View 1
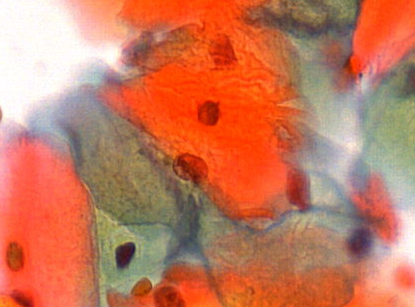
Papanicolaou-stained cervical smear.
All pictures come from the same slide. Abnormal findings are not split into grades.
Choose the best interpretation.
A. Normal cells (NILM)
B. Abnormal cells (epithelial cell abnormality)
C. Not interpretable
A. Normal cells (NILM)
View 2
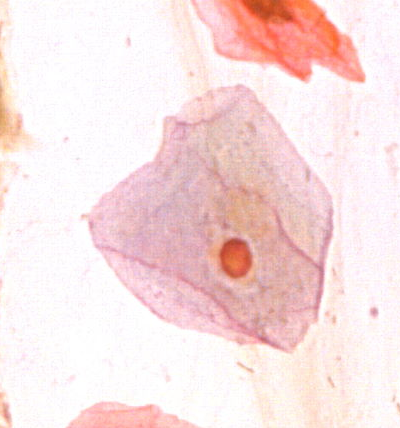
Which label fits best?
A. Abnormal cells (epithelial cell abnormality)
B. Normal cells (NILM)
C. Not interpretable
B. Normal cells (NILM)
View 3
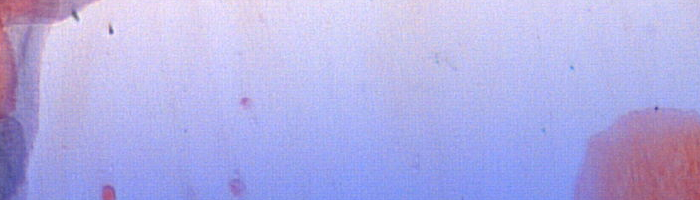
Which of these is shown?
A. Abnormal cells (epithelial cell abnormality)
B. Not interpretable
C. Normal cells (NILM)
B. Not interpretable